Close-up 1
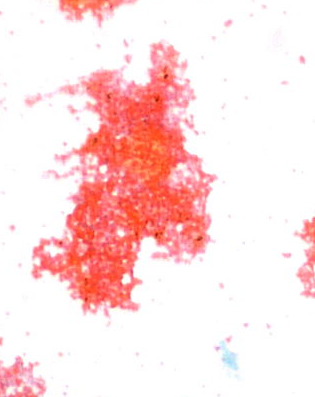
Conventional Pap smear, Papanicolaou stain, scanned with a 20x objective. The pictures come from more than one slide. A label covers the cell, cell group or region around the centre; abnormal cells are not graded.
Screening result: not suitable for evaluation
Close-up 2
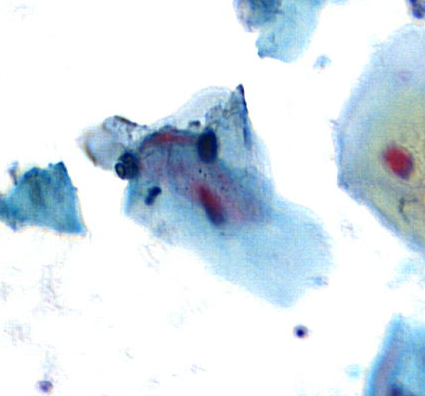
Screening result: not suitable for evaluation
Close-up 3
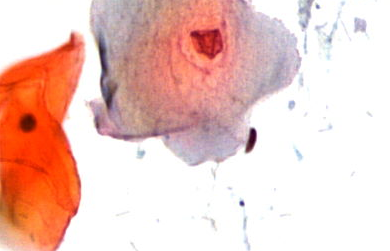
Screening result: normal, NILM
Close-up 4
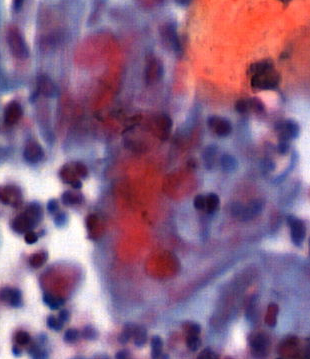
Screening result: not suitable for evaluation
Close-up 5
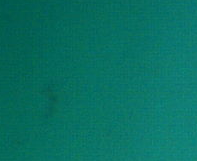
Screening result: not suitable for evaluation
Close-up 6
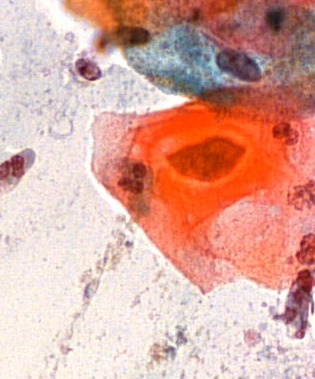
Screening result: abnormal epithelial cells
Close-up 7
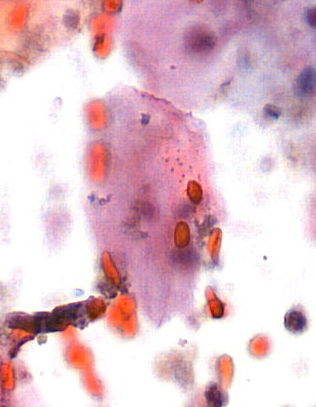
Screening result: not suitable for evaluation
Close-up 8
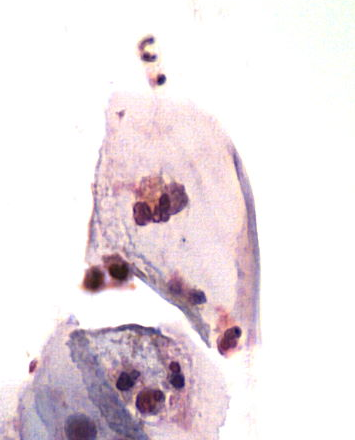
Screening result: normal, NILM